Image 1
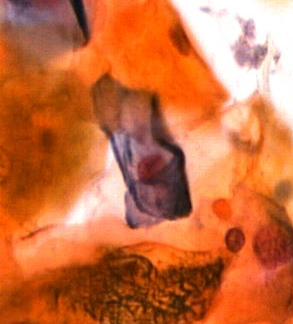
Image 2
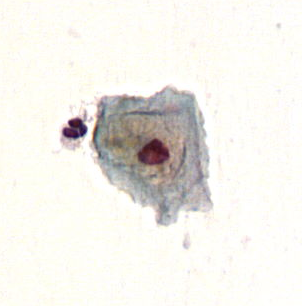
Conventional Pap smear, Papanicolaou stain, scanned with a 20x objective.
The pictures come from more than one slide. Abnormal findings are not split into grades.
Image 1: no epithelial abnormality (NILM)
Image 2: no epithelial abnormality (NILM)